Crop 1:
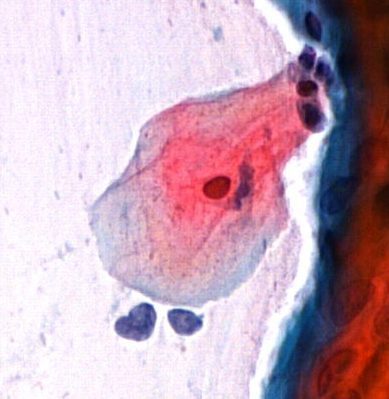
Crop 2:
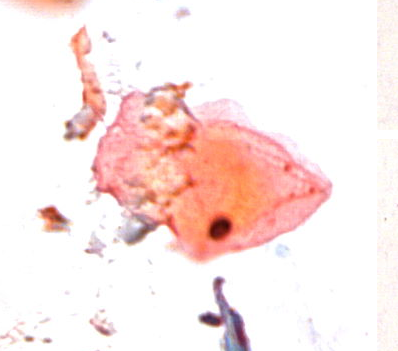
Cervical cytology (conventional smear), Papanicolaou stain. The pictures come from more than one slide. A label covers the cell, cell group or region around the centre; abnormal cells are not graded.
Crop 1: normal, NILM
Crop 2: normal, NILM